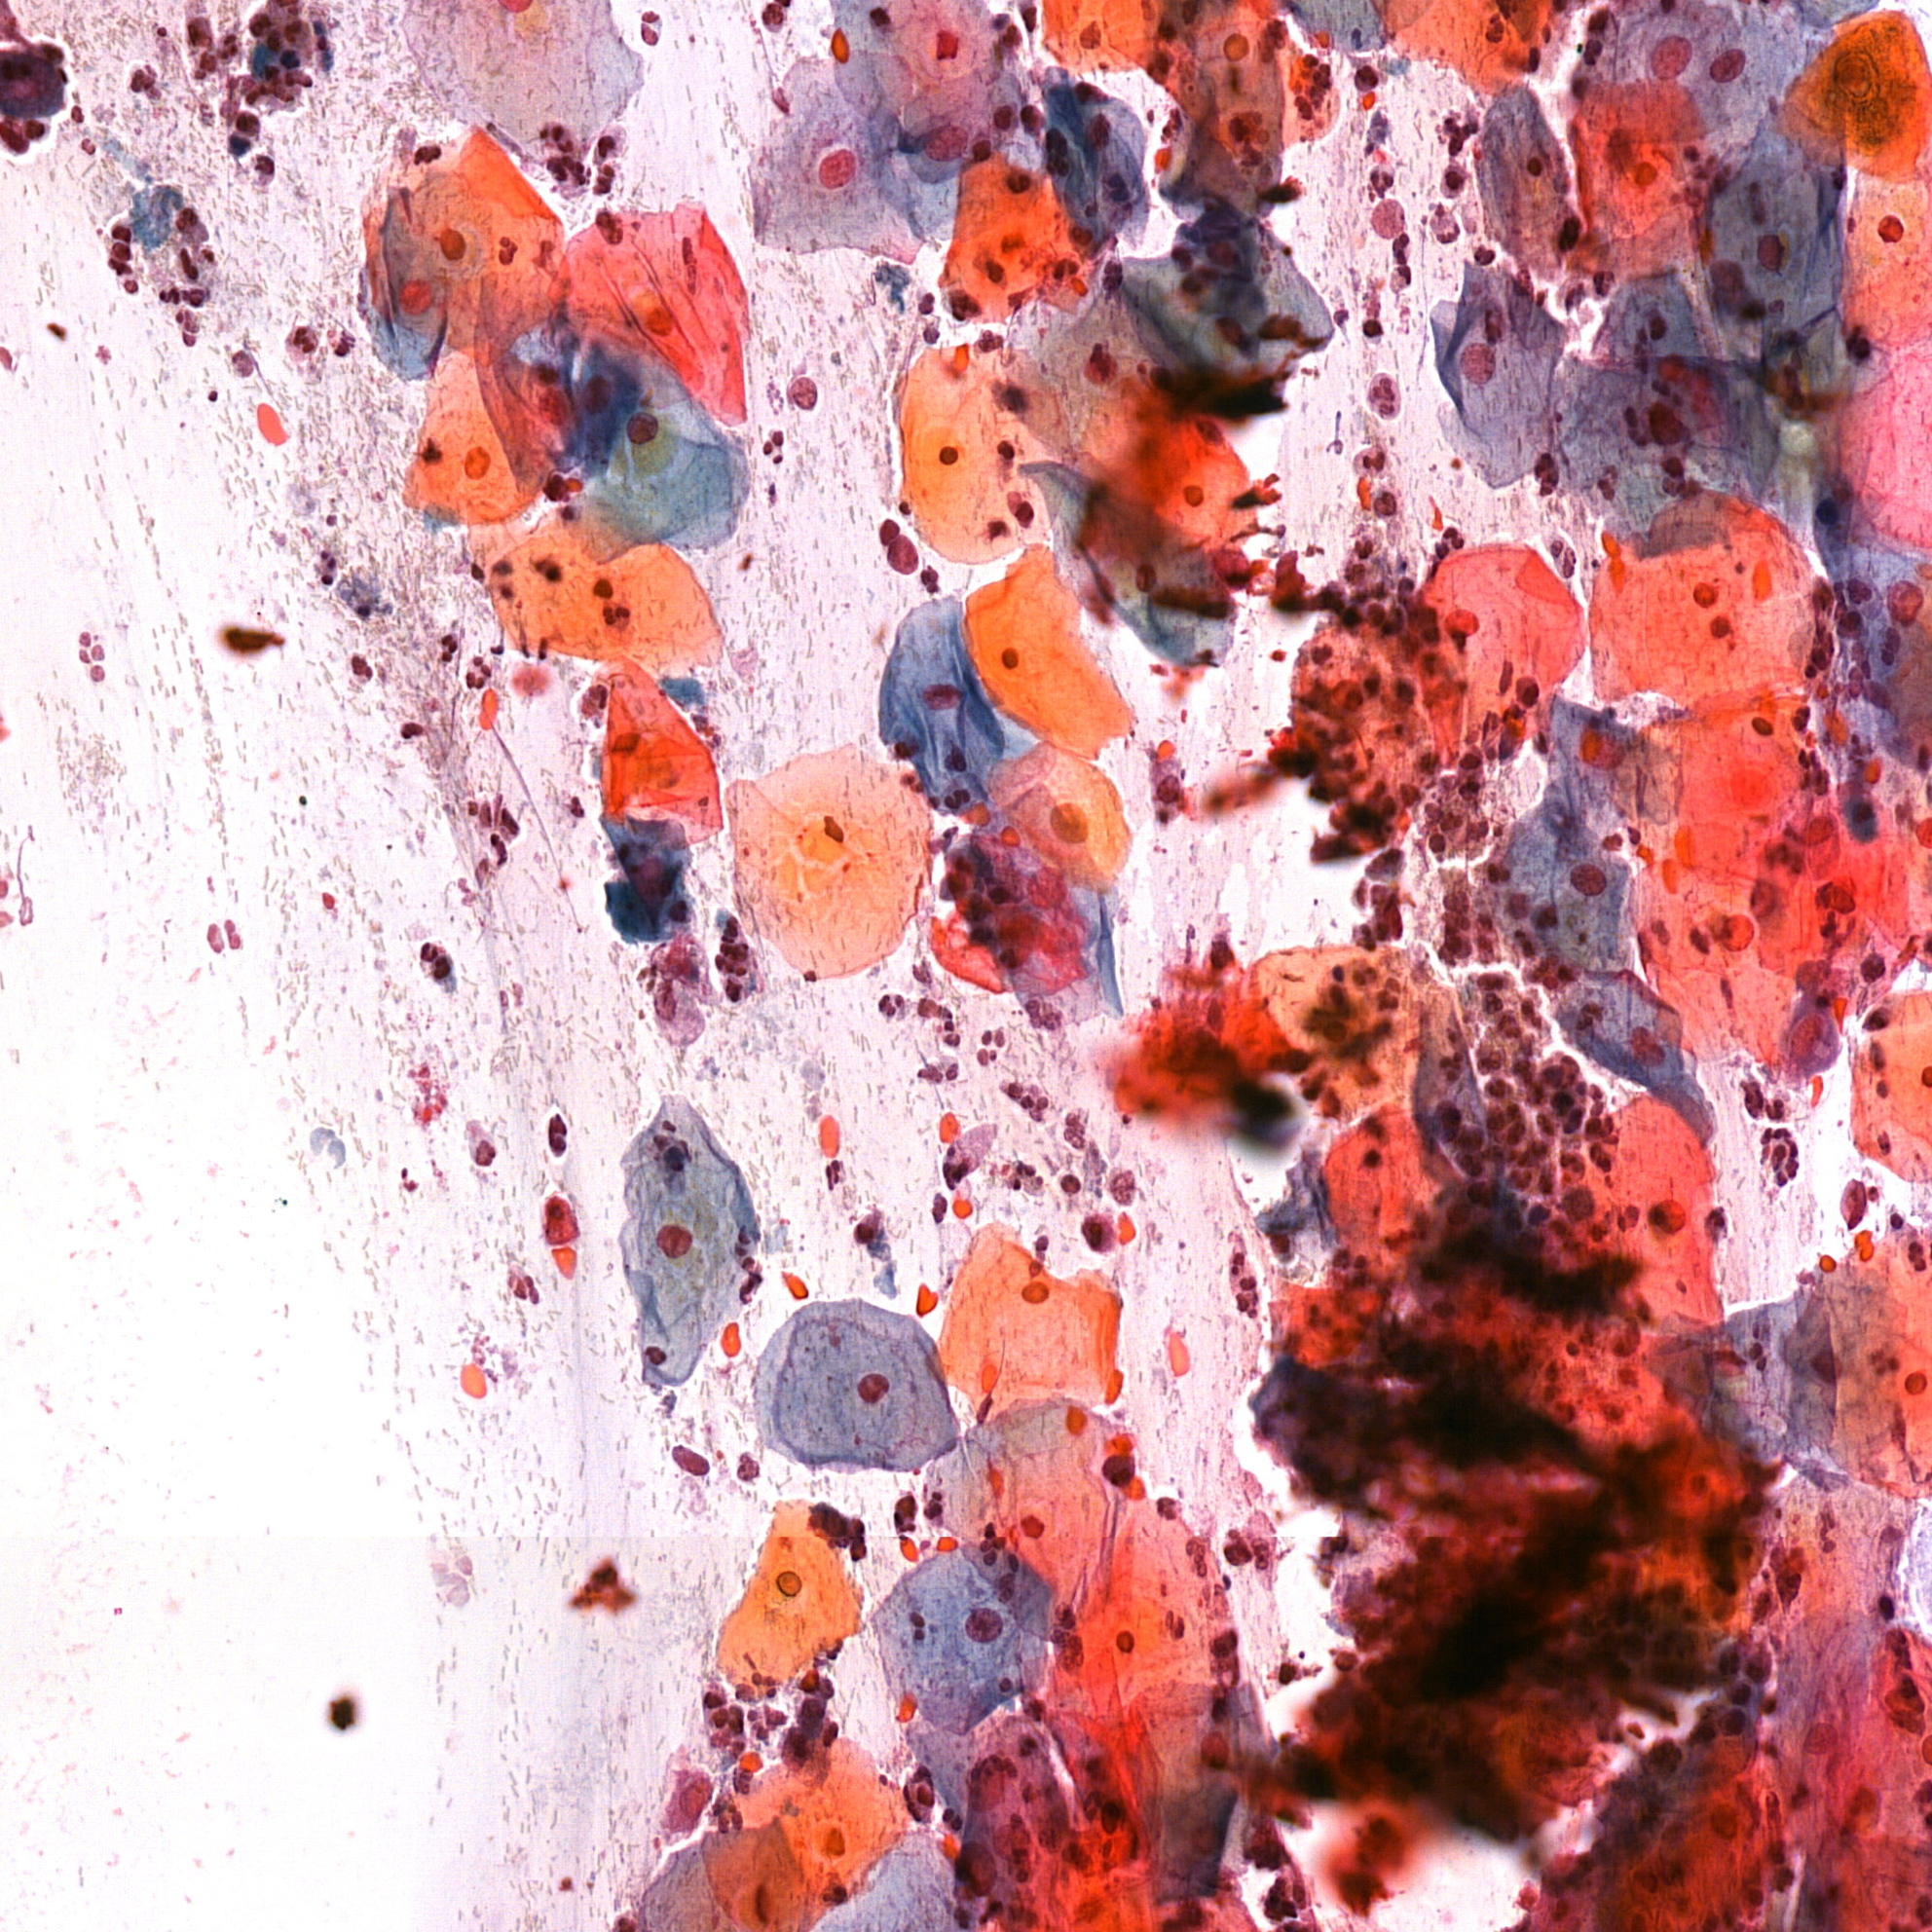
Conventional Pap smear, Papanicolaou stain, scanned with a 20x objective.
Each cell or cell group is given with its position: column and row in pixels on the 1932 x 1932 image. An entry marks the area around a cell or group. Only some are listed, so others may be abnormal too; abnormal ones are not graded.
Abnormal epithelial cells: column 1916, row 692
Normal cells (NILM): column 1345, row 16; column 887, row 173; column 1523, row 178; column 1530, row 393; column 650, row 444; column 1557, row 868; column 692, row 1236; column 1766, row 1365; column 852, row 1387
Not suitable for evaluation: column 1243, row 1732